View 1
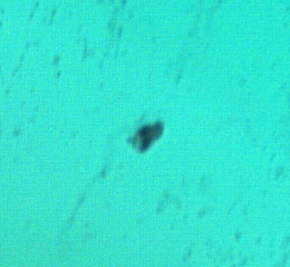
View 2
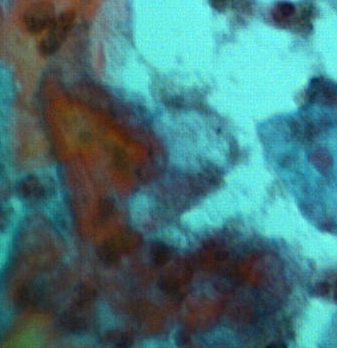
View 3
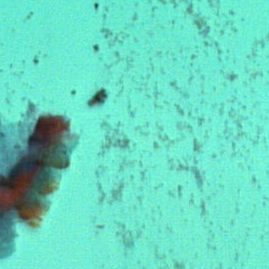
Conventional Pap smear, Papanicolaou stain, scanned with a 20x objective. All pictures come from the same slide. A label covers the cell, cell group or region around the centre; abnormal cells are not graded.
View 1: not interpretable
View 2: not interpretable
View 3: not interpretable